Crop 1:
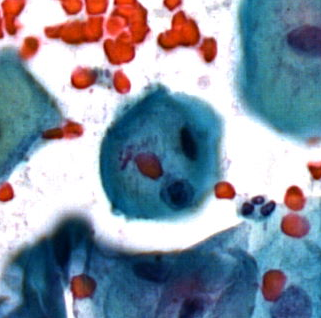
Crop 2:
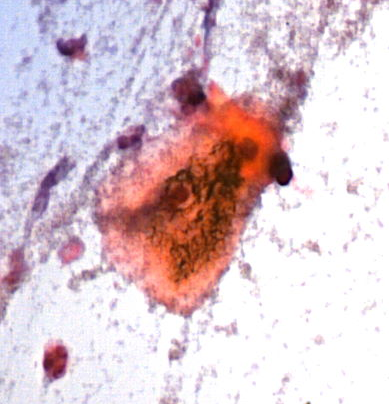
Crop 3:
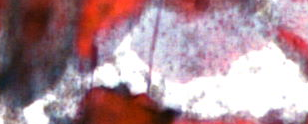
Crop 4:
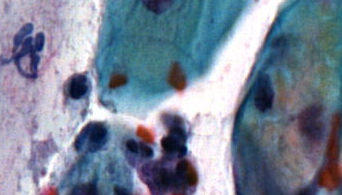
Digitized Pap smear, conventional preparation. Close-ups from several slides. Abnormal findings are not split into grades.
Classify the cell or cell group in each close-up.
Crop 1: normal cells (NILM)
Crop 2: not suitable for evaluation
Crop 3: not suitable for evaluation
Crop 4: abnormal epithelial cells